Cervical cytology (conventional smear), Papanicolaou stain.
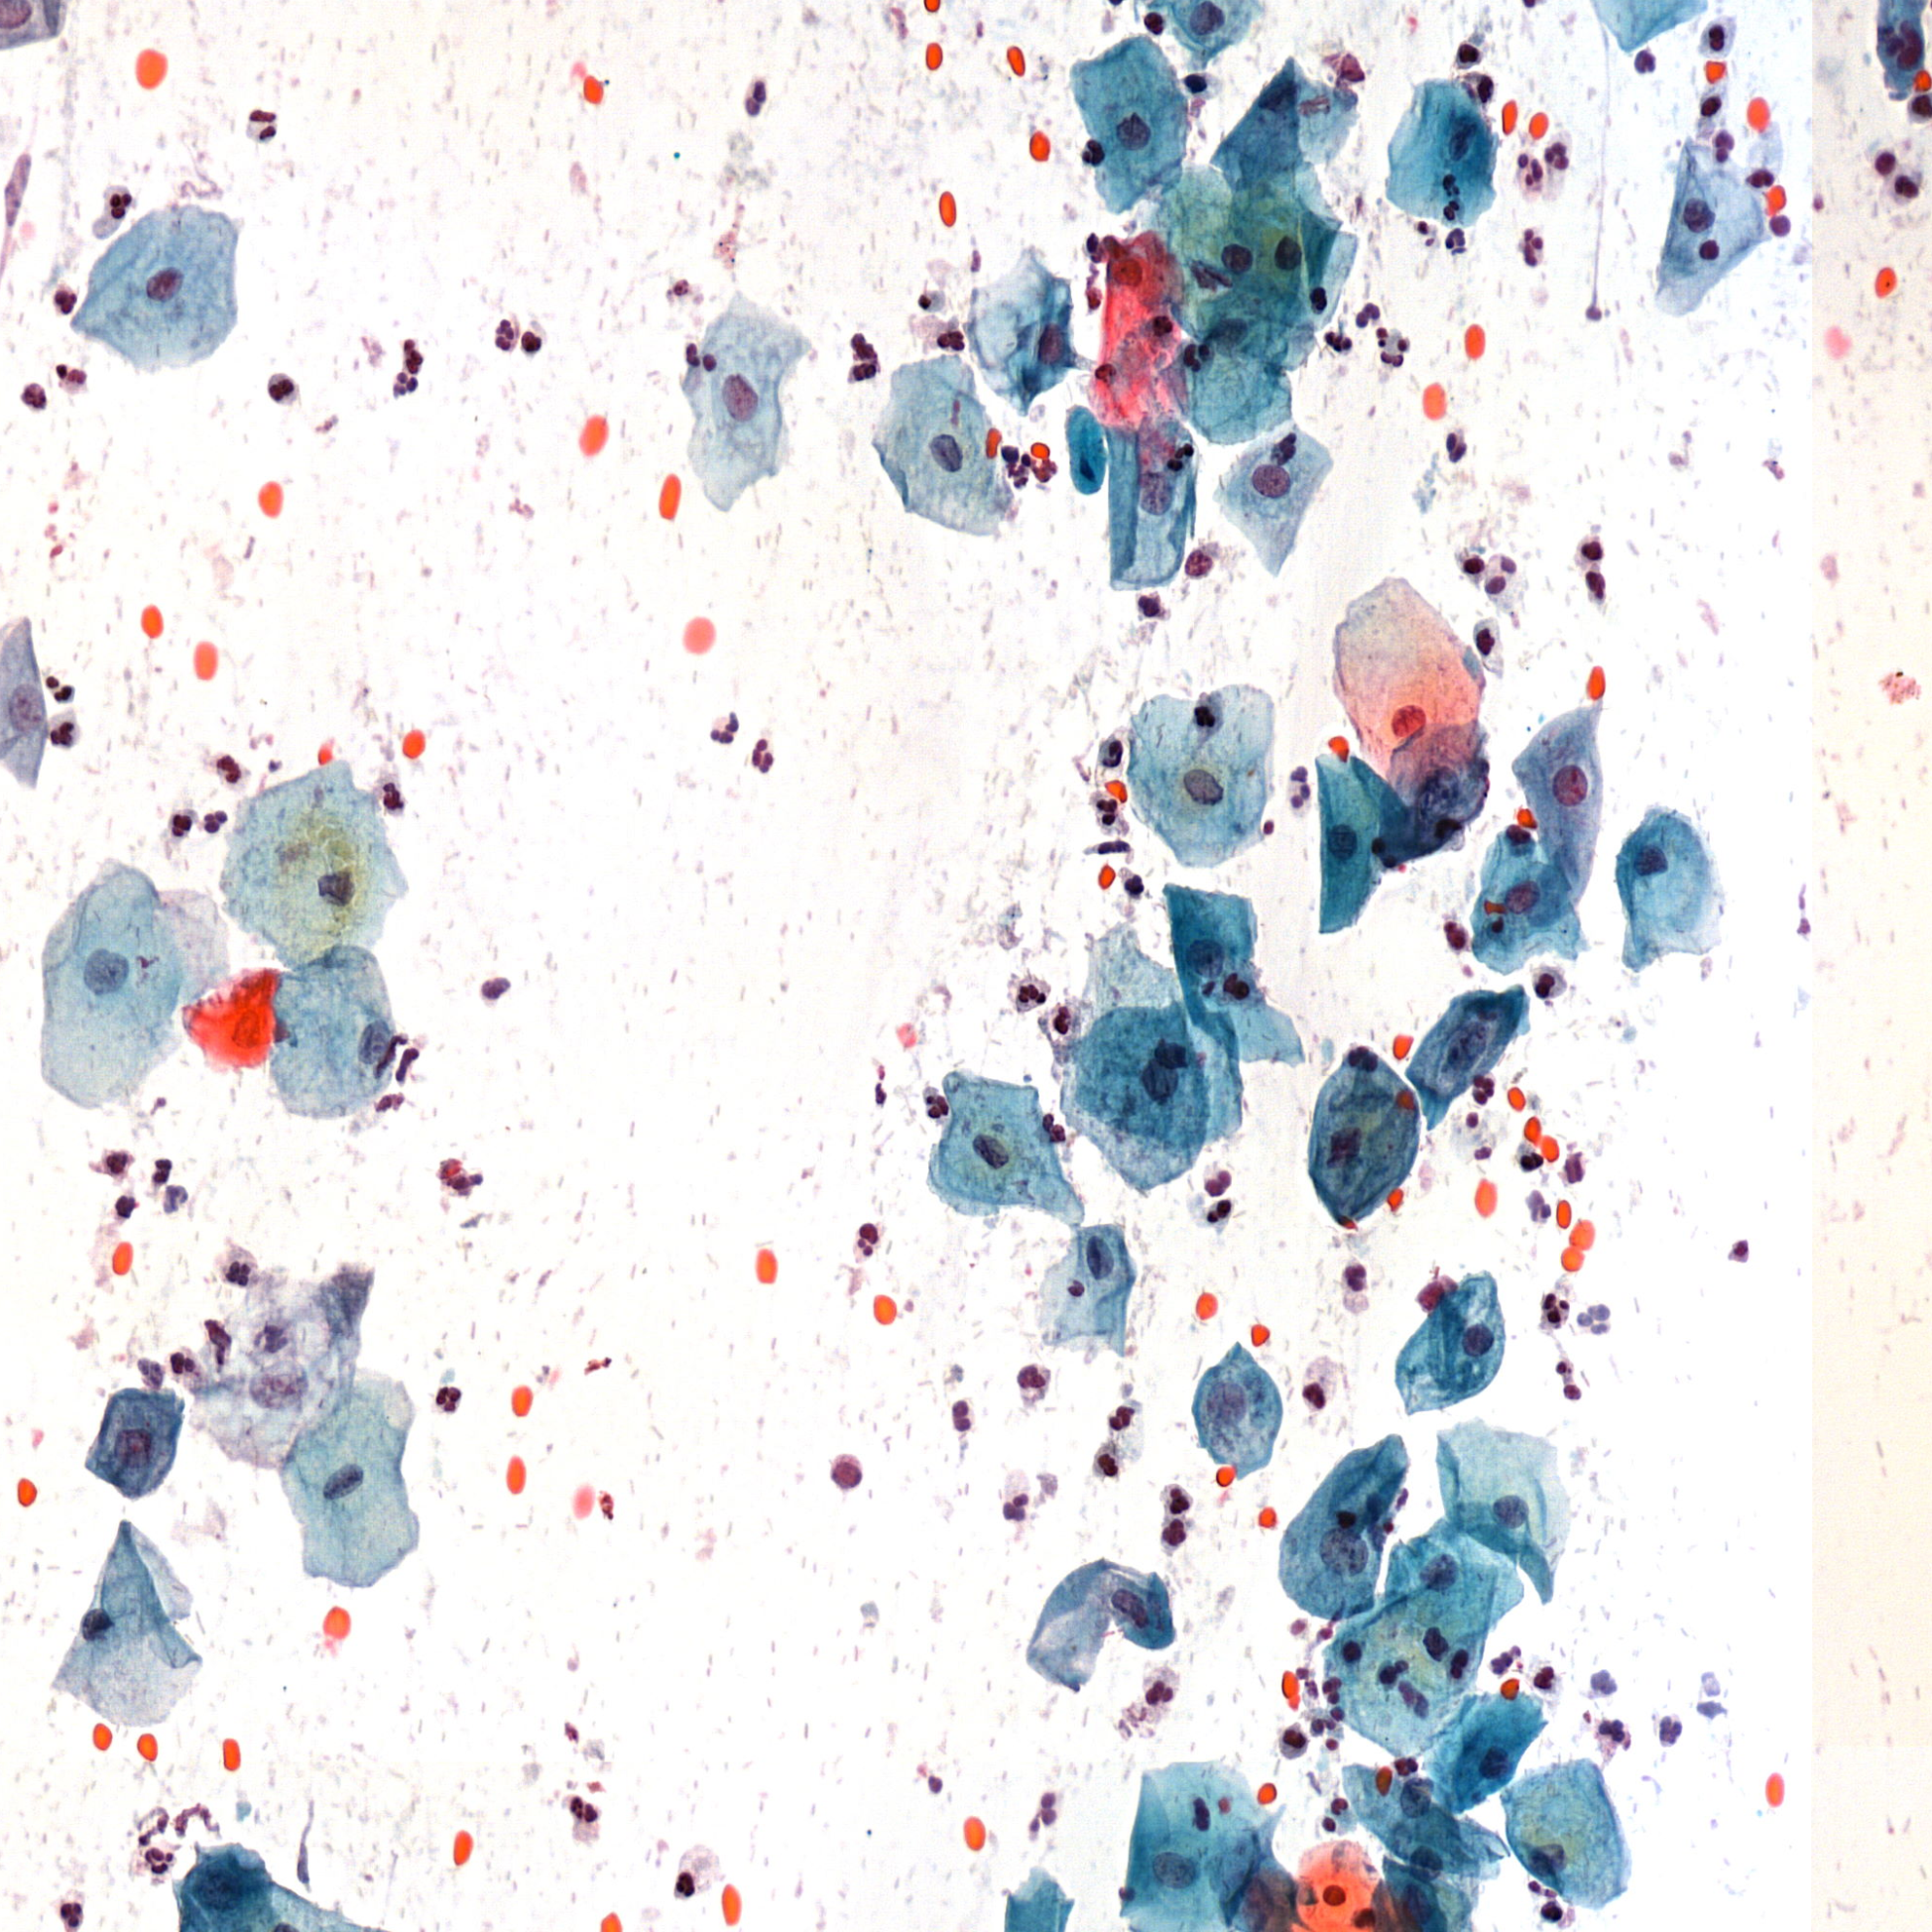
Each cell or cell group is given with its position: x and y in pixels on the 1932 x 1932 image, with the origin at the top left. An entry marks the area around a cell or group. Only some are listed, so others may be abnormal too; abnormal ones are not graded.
Abnormal epithelial cells: x=1204, y=18; x=1389, y=1843; x=267, y=1893; x=1443, y=1928
Normal cells (NILM): x=1443, y=151; x=1711, y=231; x=167, y=287; x=1023, y=328; x=746, y=403; x=946, y=448; x=1406, y=754; x=1202, y=772; x=1666, y=888; x=314, y=941; x=131, y=984; x=1178, y=1040; x=997, y=1144; x=1451, y=1343; x=1239, y=1415; x=336, y=1480; x=124, y=1630; x=1214, y=1836; x=1571, y=1836